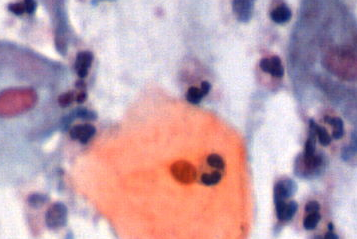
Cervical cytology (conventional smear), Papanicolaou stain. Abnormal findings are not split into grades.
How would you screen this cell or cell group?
Not interpretable.